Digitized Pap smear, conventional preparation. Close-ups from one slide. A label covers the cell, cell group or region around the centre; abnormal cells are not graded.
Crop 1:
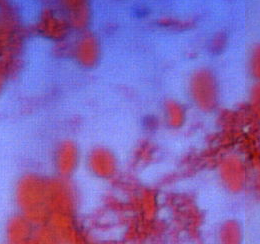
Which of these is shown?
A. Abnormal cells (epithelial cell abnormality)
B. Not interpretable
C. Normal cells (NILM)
B. Not interpretable
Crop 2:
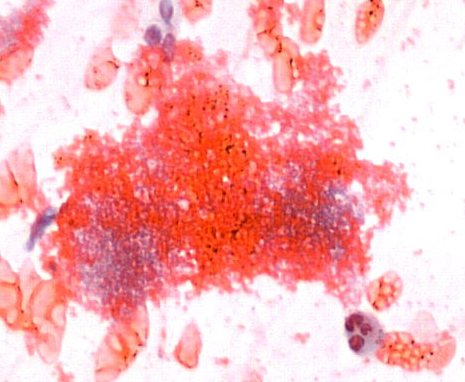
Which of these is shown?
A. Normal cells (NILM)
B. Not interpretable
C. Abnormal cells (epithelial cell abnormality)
B. Not interpretable